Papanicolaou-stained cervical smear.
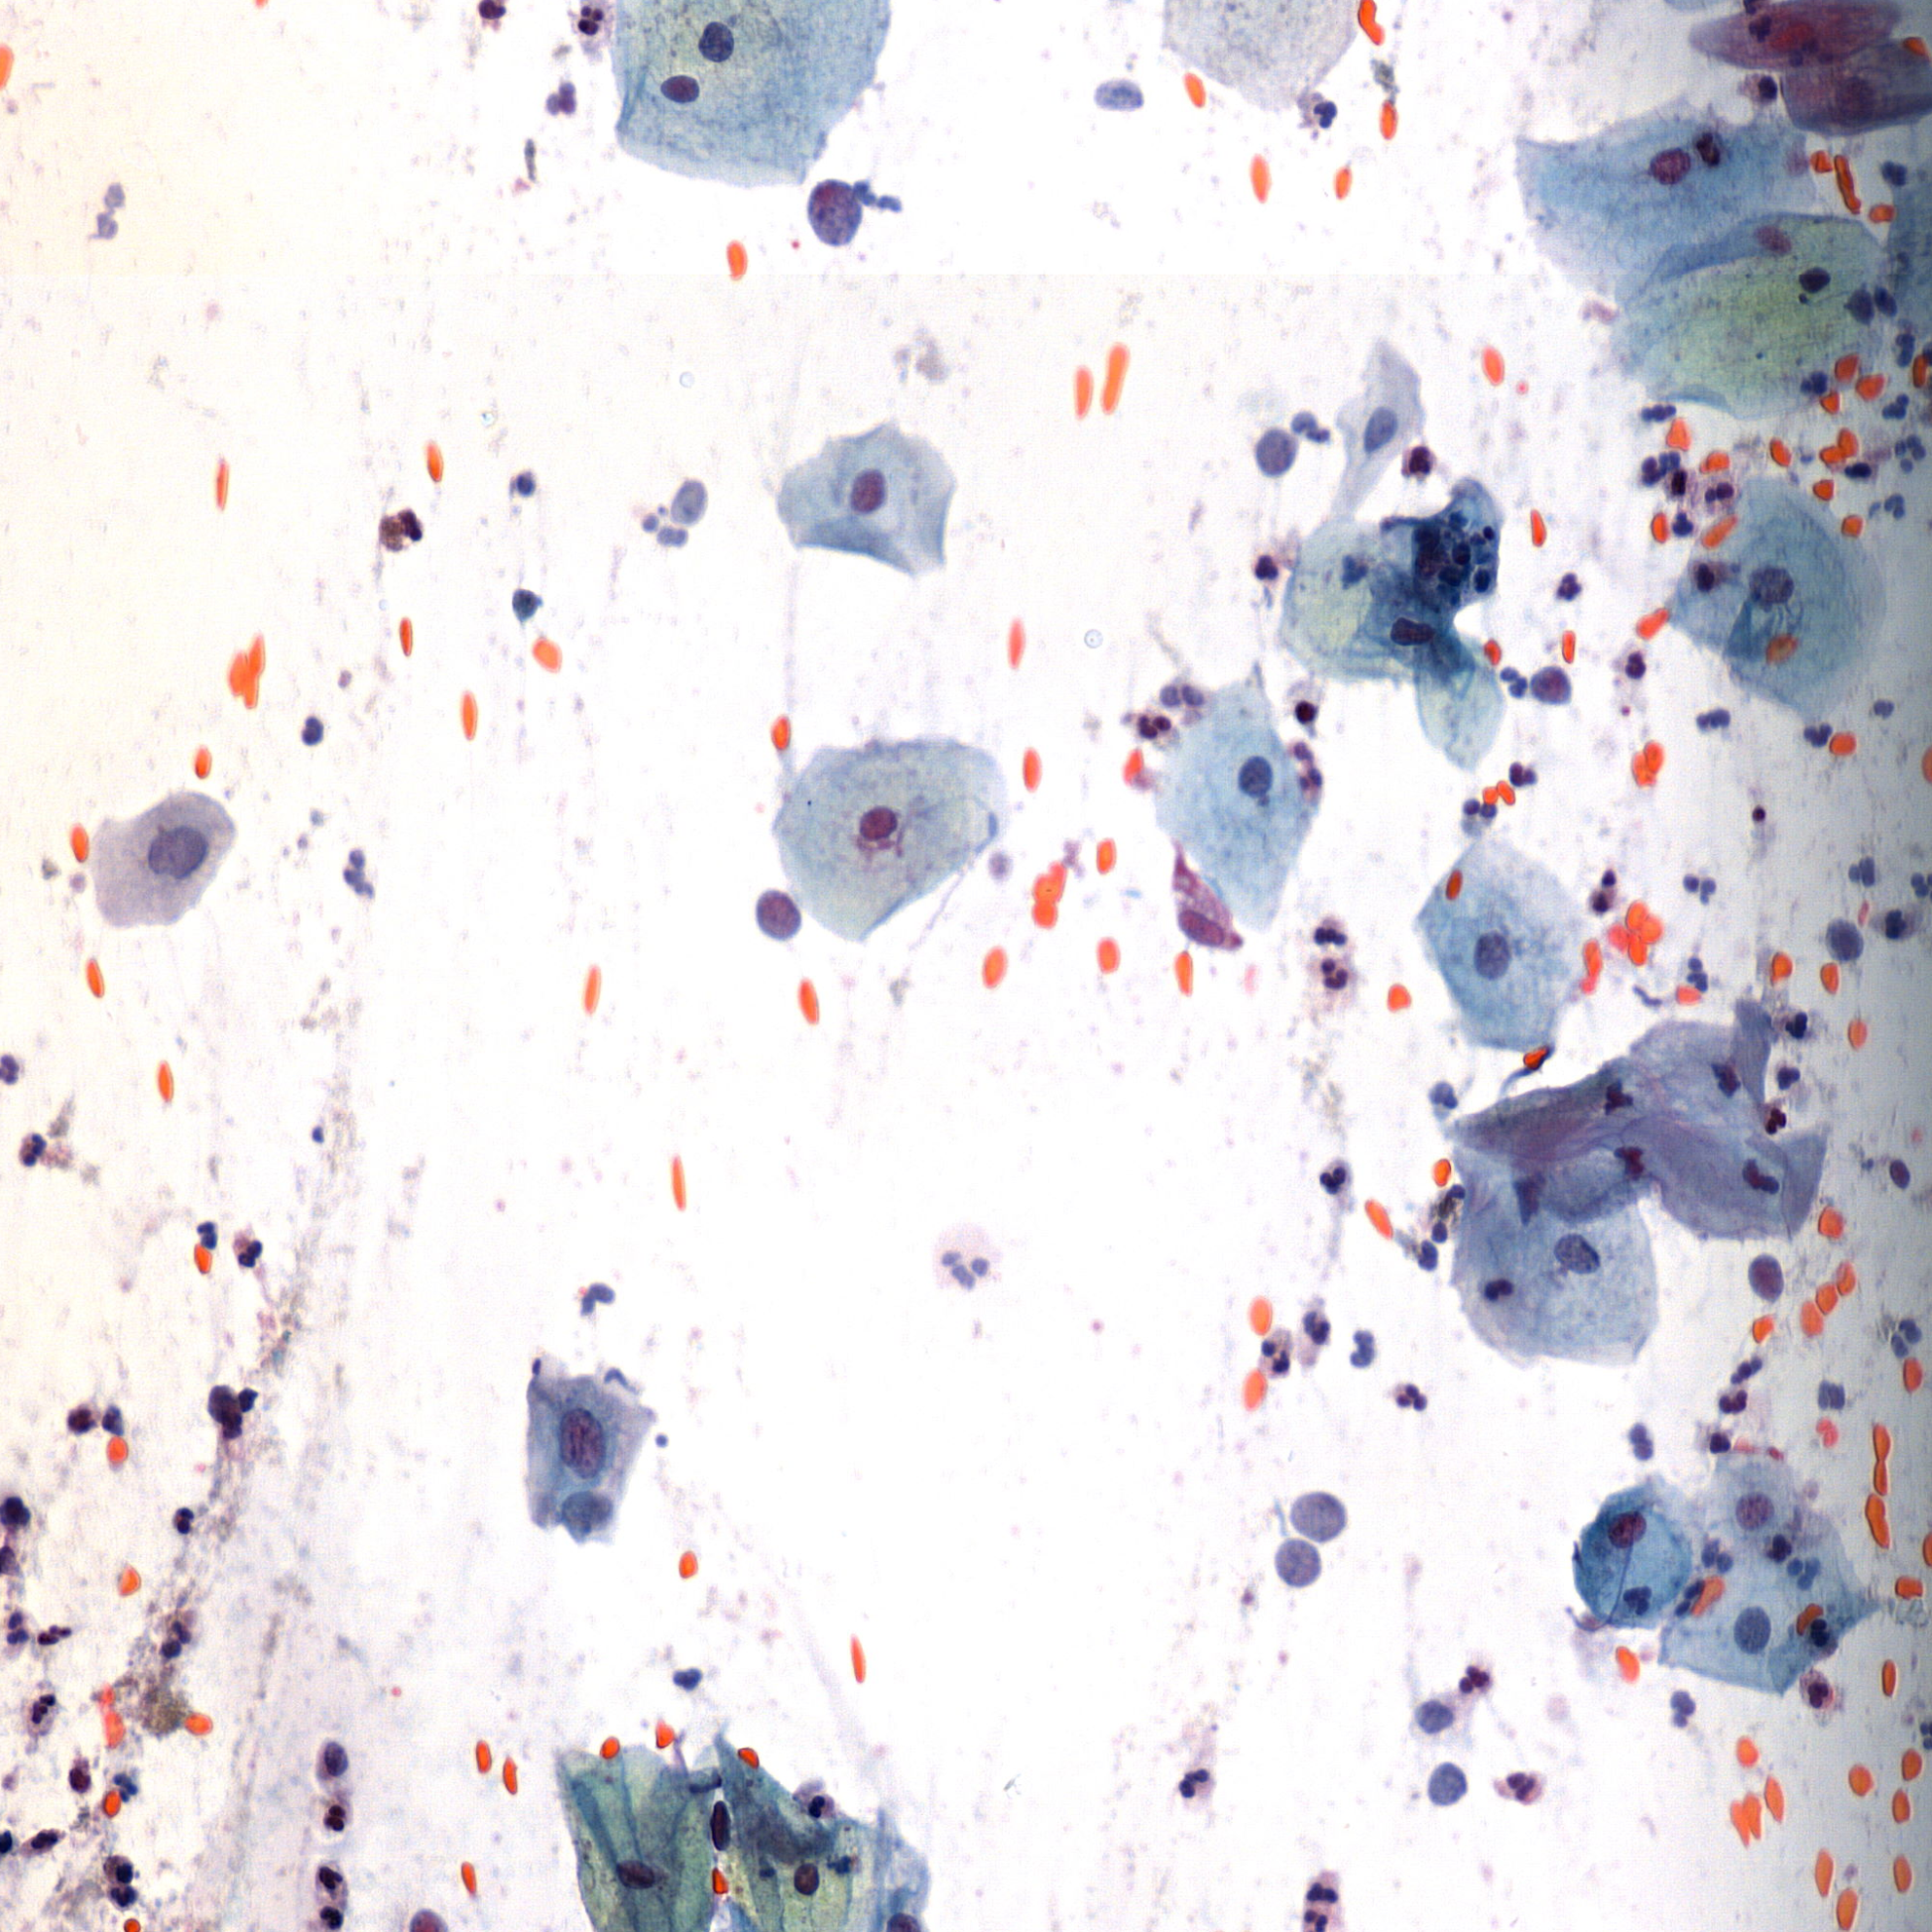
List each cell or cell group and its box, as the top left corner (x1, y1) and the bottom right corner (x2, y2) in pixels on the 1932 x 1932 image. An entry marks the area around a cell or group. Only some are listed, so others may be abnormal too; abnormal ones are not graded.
1. Normal cells (NILM): x1=536, y1=0, x2=979, y2=269
2. Normal cells (NILM): x1=688, y1=341, x2=1035, y2=662
3. Normal cells (NILM): x1=1063, y1=585, x2=1405, y2=1002
4. Epithelial cell abnormality: x1=434, y1=1284, x2=727, y2=1626
5. Normal cells (NILM): x1=180, y1=1739, x2=443, y2=1932